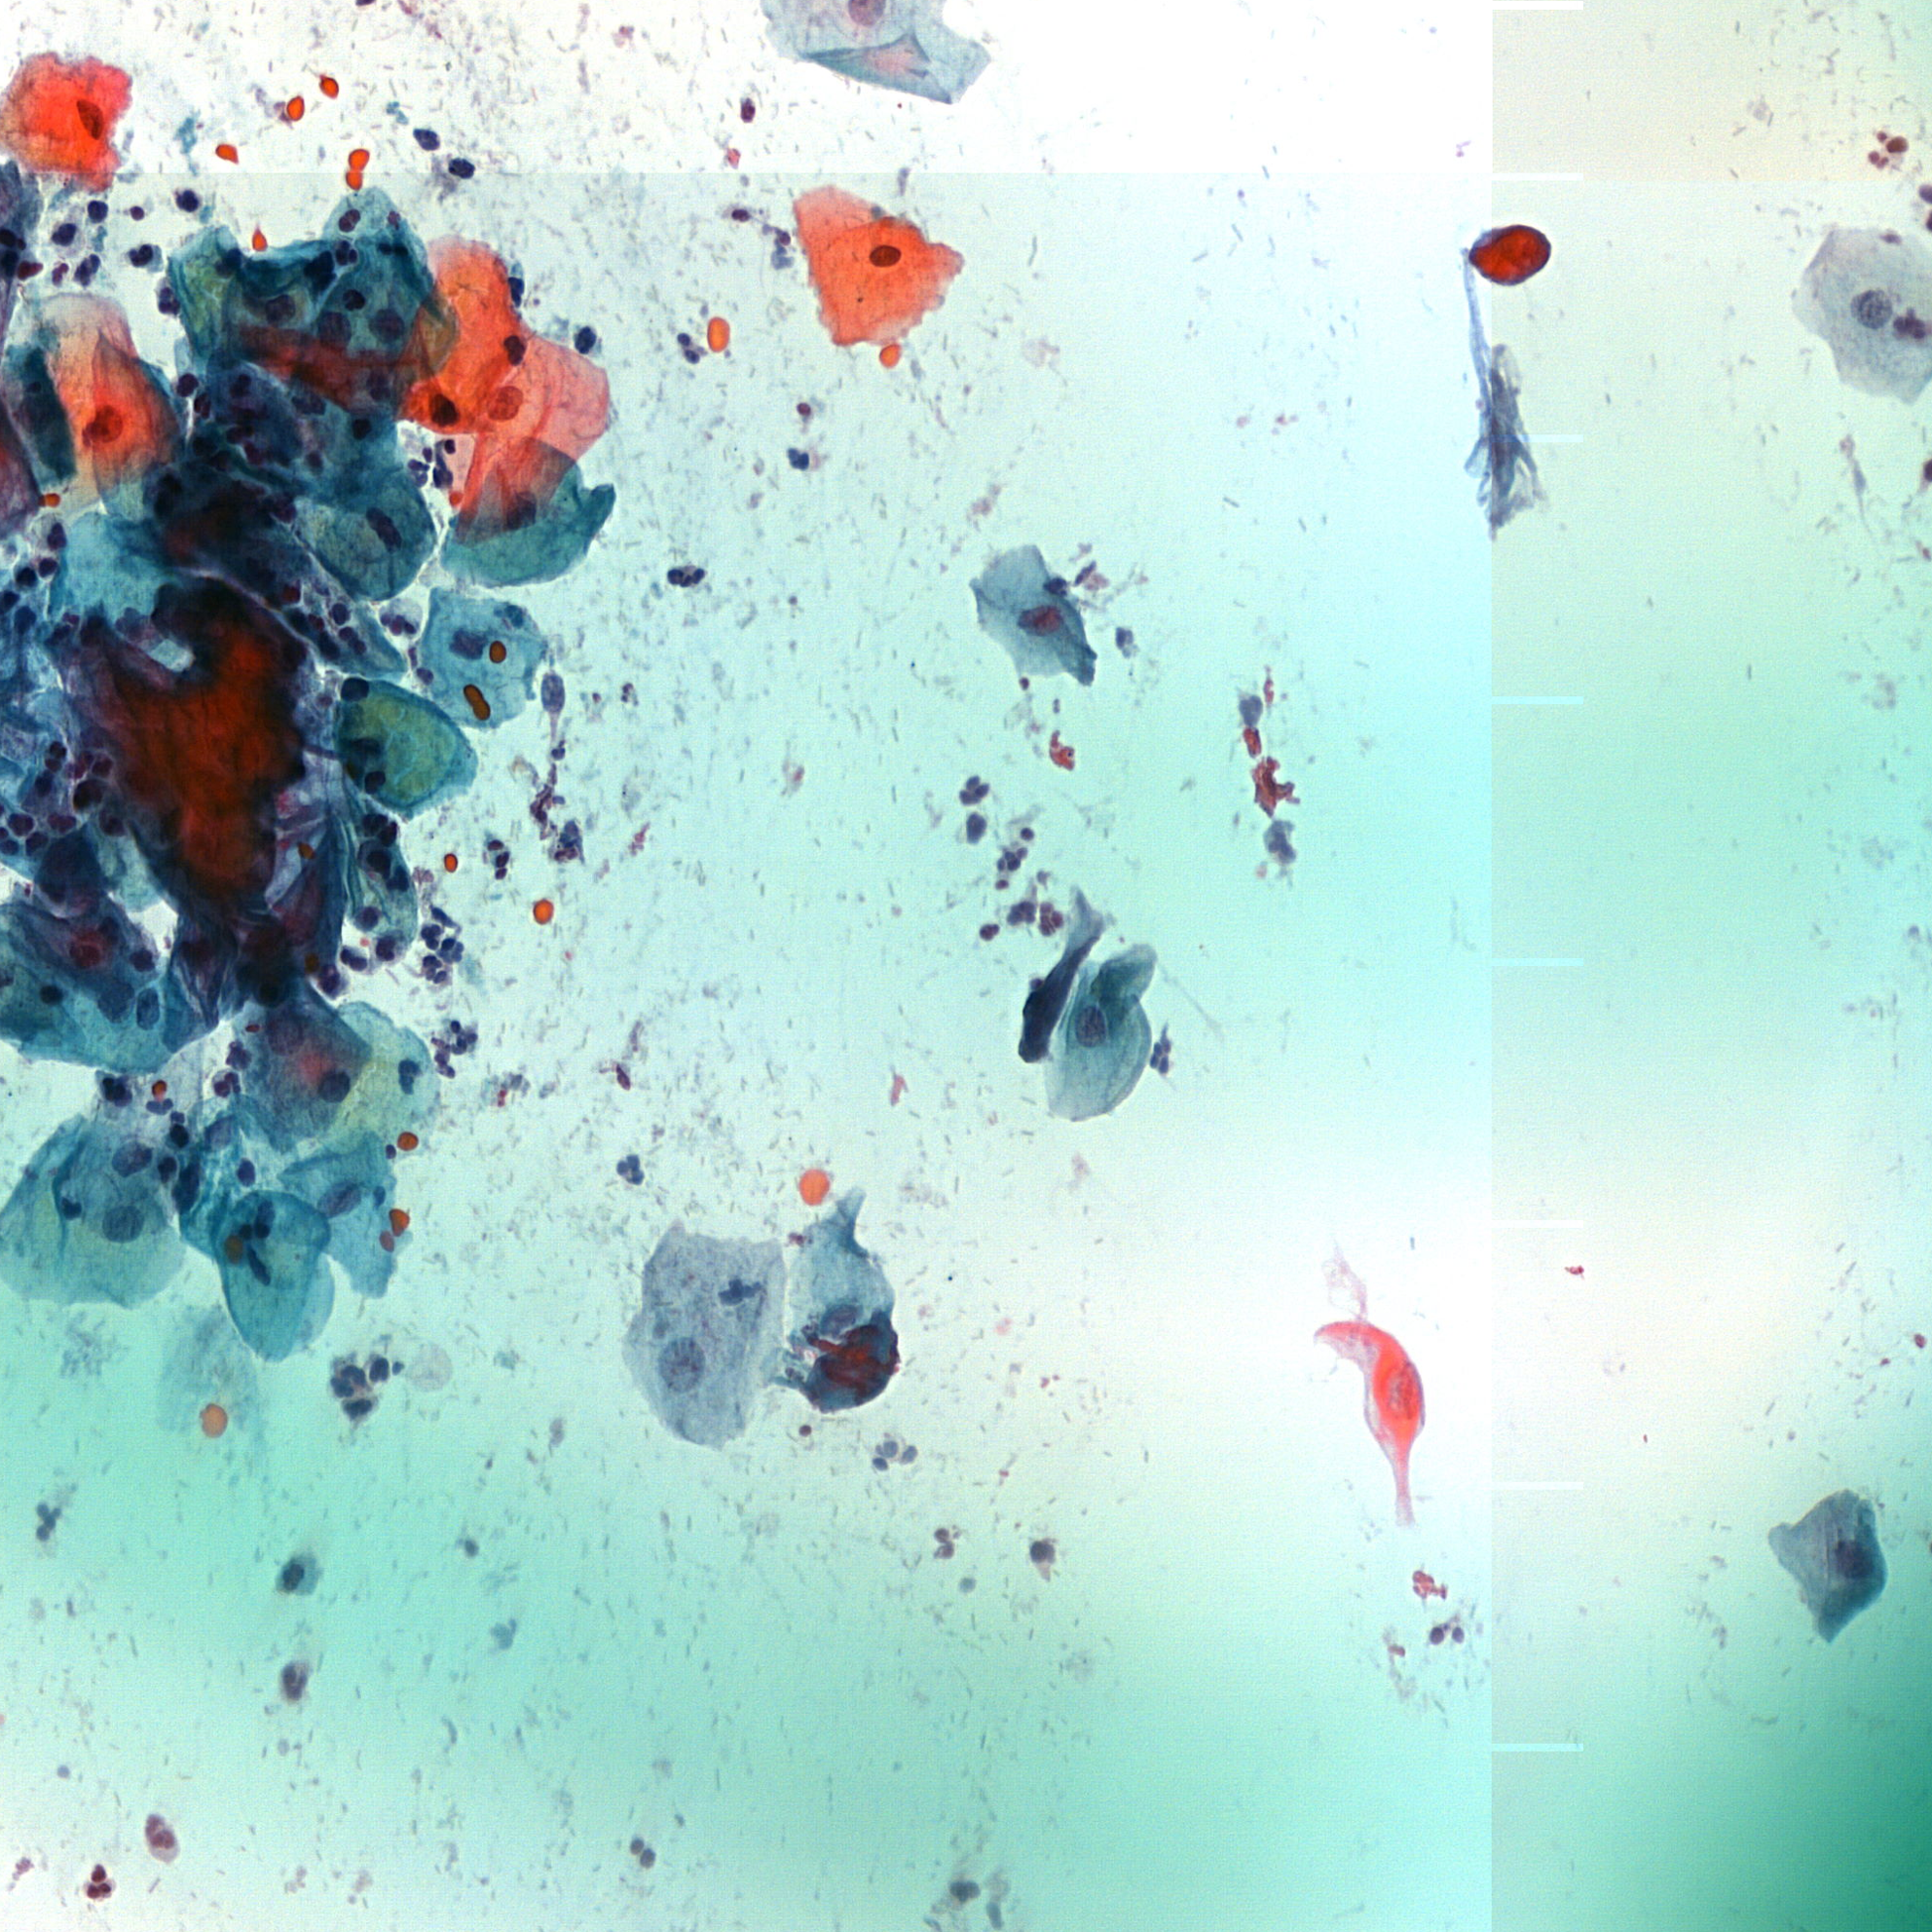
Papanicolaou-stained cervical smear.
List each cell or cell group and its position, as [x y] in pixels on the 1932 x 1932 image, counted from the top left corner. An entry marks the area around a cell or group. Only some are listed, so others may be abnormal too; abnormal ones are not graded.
Abnormal epithelial cells at [313 302]
Normal cells (NILM) at [1873 312]
Normal cells (NILM) at [1034 614]
Normal cells (NILM) at [480 661]
Normal cells (NILM) at [102 985]
Normal cells (NILM) at [1088 1035]
Normal cells (NILM) at [318 1167]
Normal cells (NILM) at [89 1213]
Normal cells (NILM) at [765 1326]